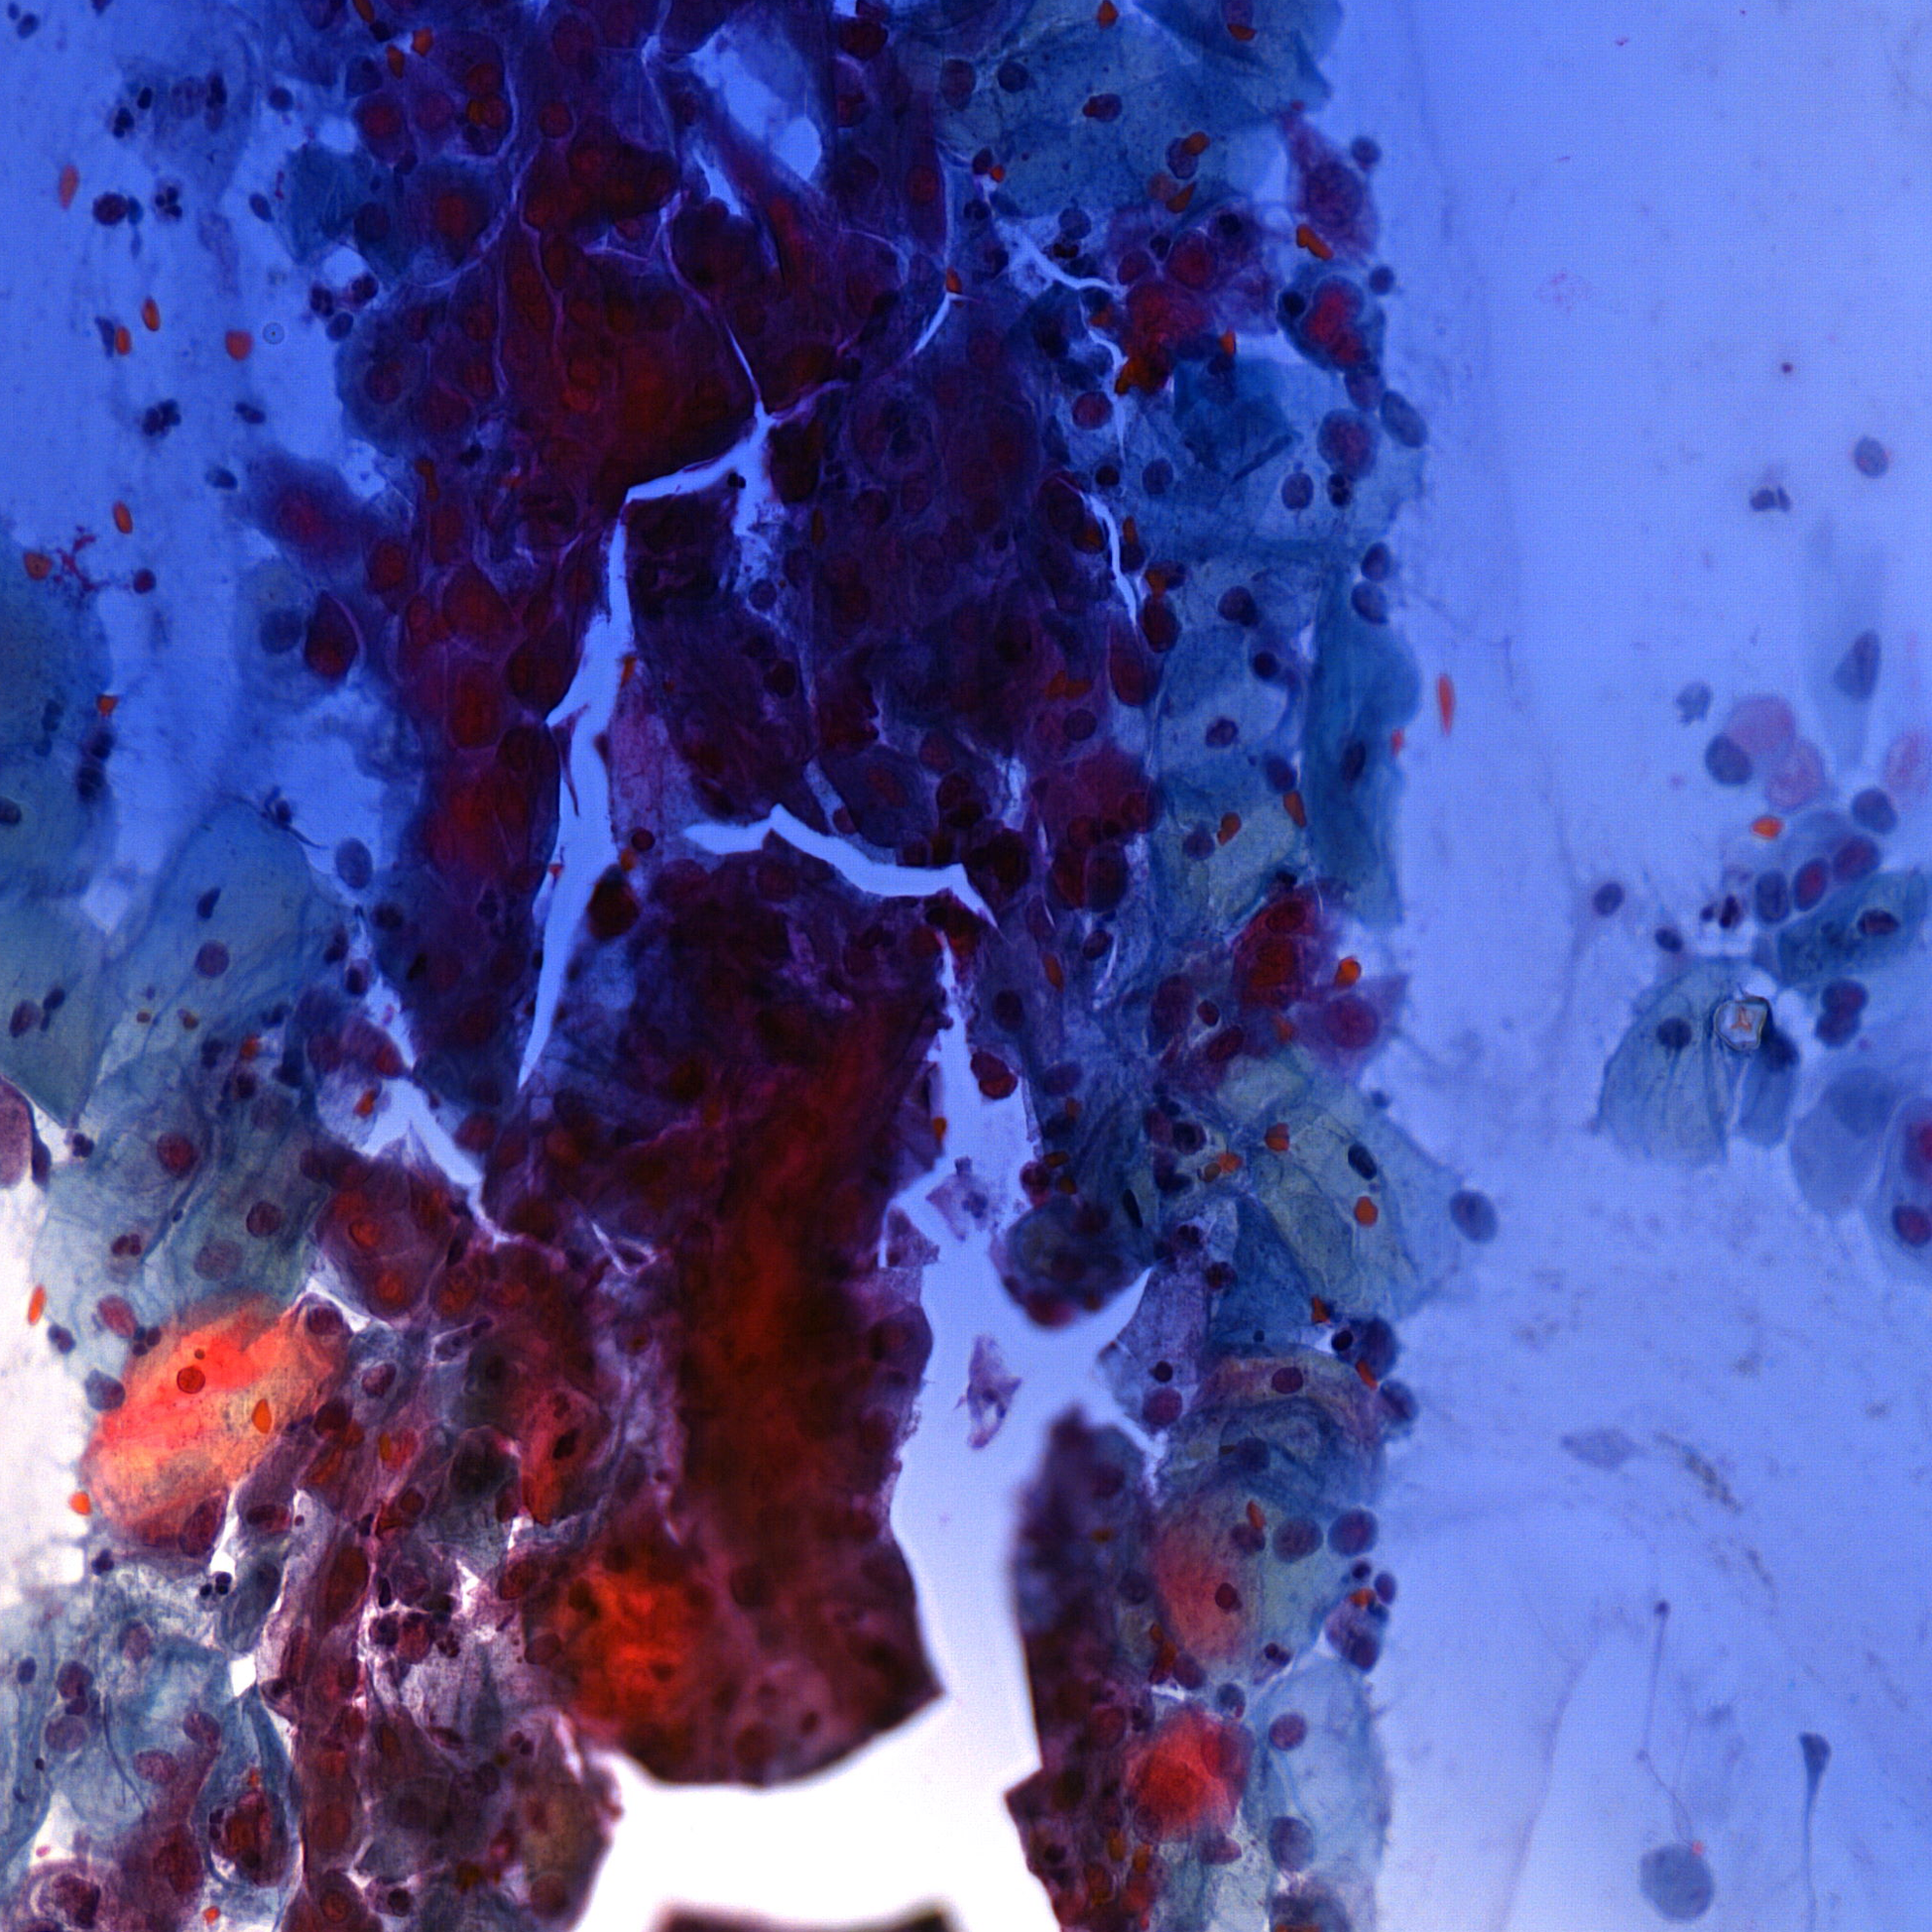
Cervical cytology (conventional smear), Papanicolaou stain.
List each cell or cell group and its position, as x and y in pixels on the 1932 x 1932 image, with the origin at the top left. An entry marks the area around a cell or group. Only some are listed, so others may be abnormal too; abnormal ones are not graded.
Normal cells (NILM): x=648, y=398; x=368, y=430